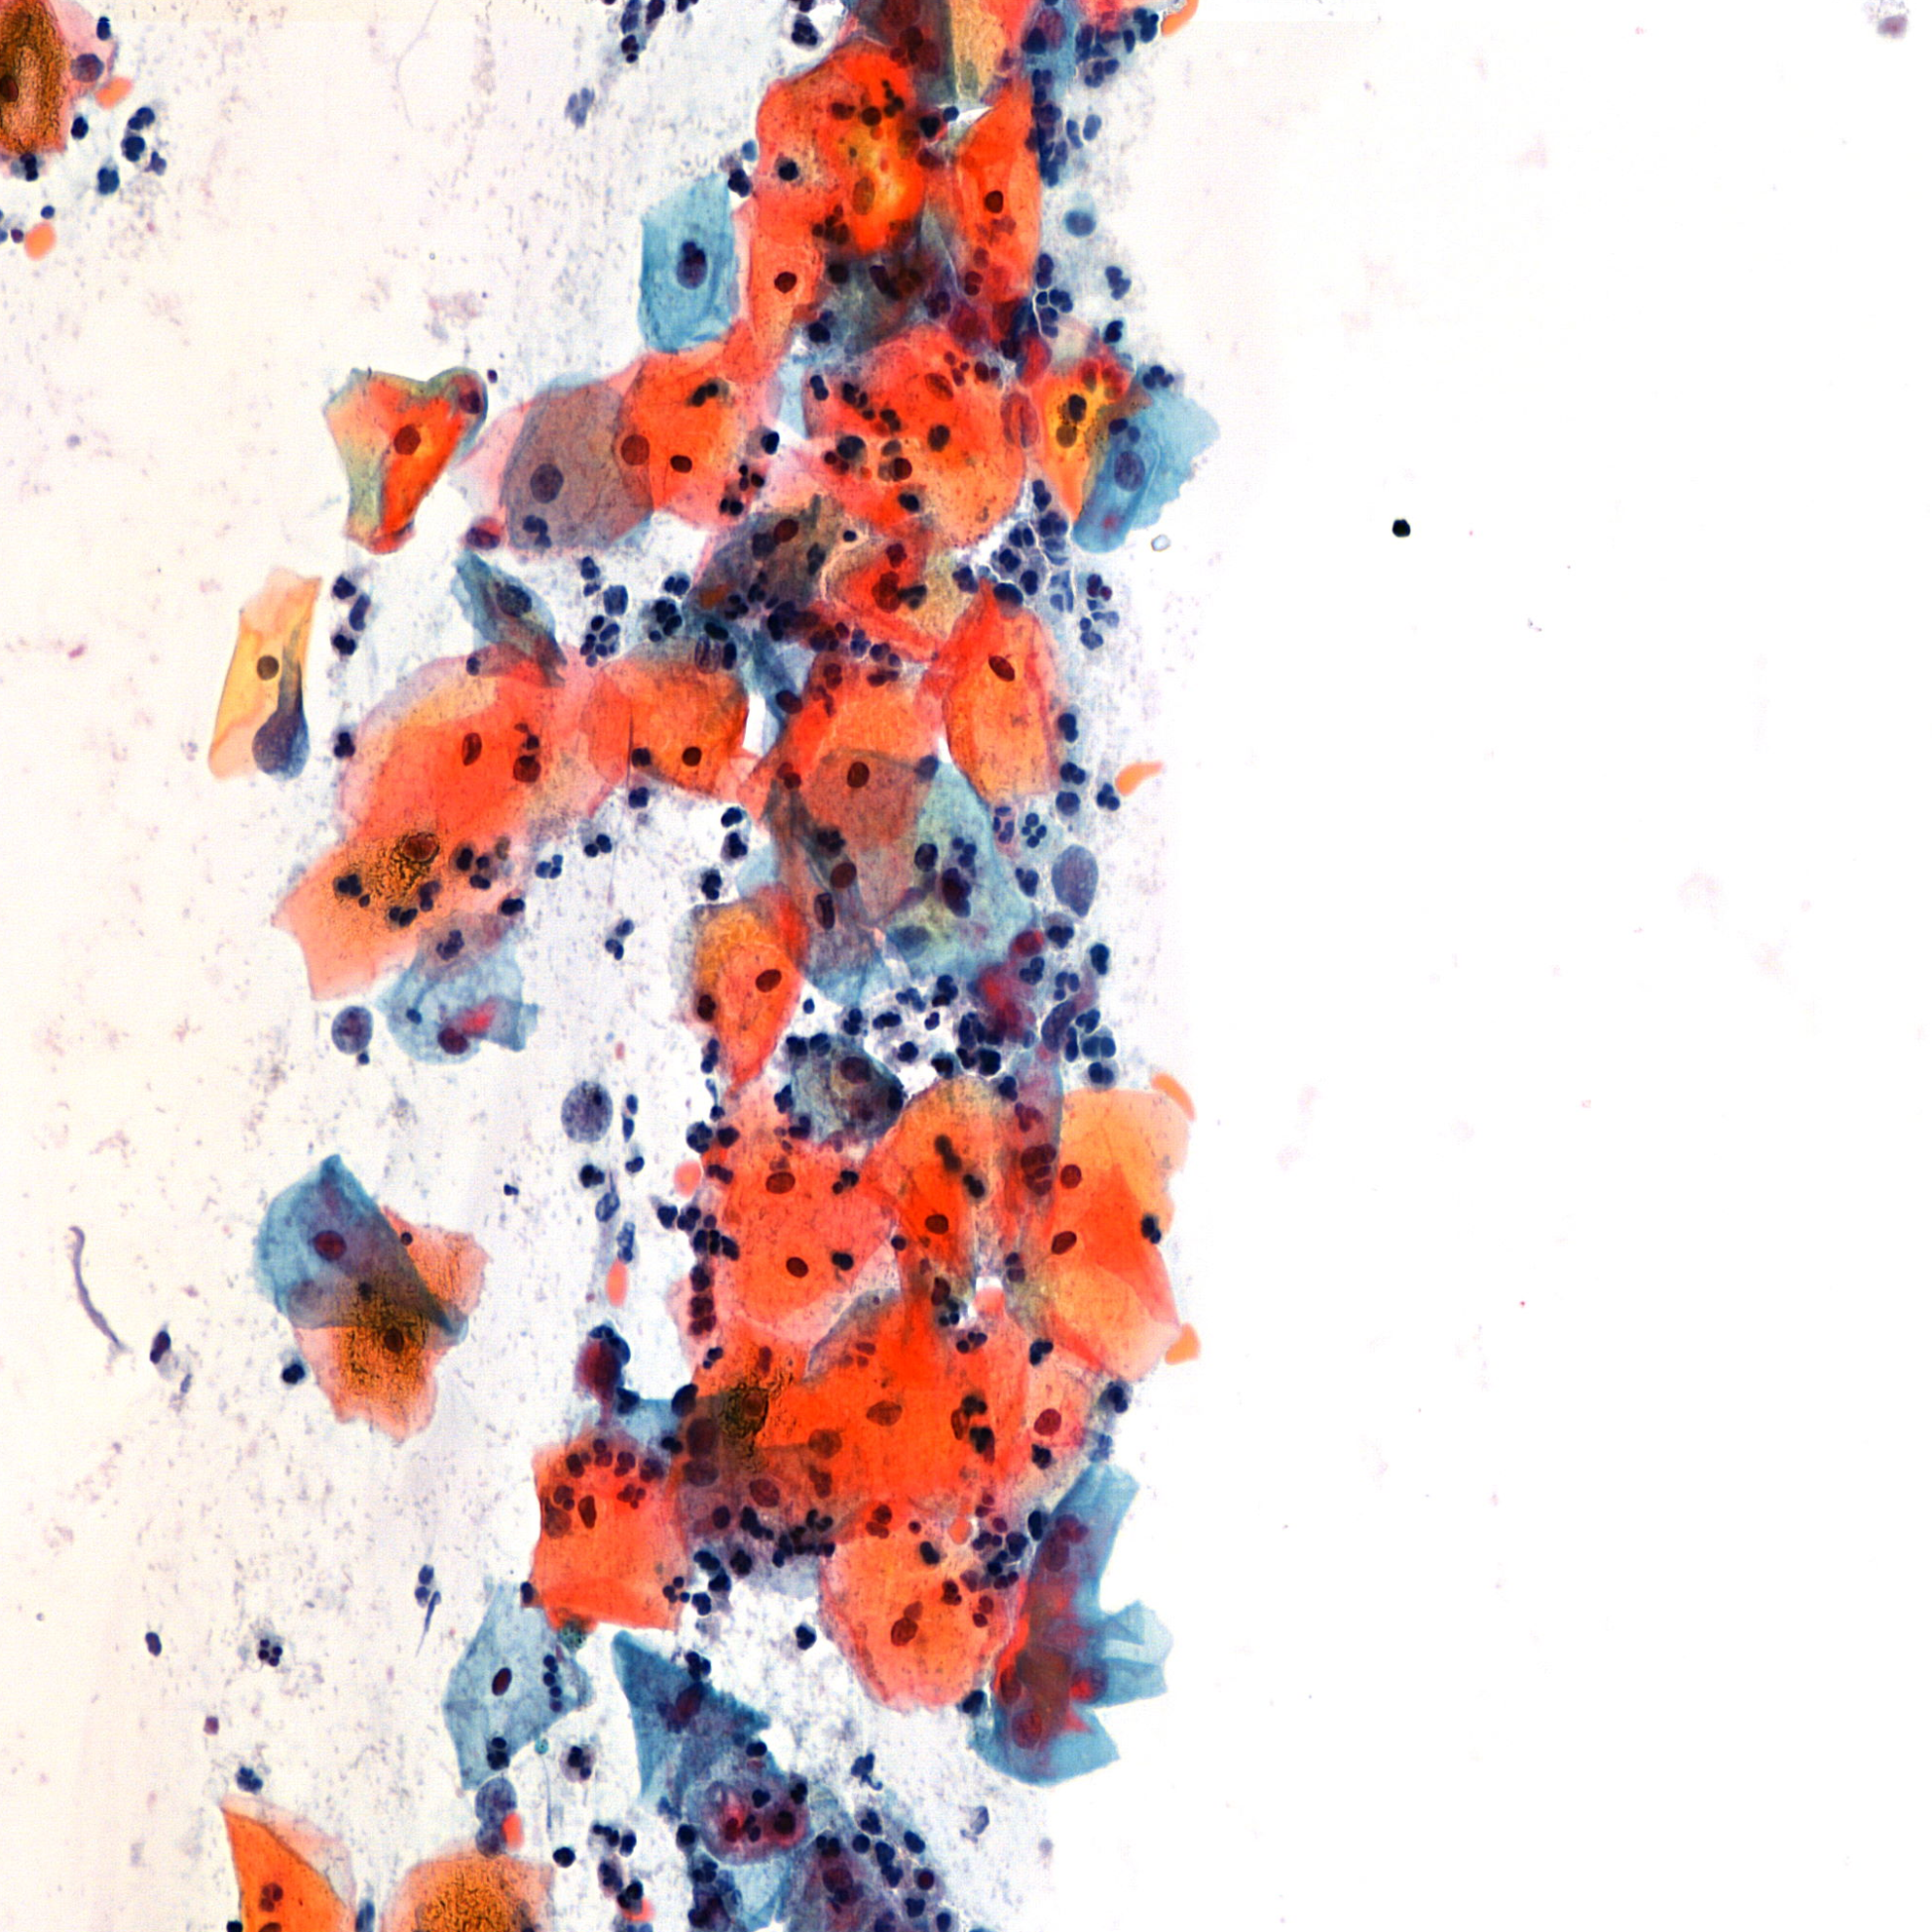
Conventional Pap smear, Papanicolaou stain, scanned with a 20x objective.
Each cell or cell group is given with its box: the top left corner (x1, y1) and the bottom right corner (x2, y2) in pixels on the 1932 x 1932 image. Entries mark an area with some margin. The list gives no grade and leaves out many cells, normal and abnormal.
- x1=984, y1=281, x2=1305, y2=634: no epithelial abnormality (NILM)